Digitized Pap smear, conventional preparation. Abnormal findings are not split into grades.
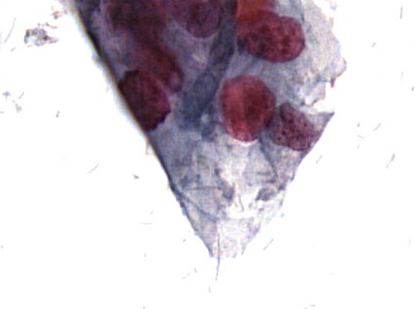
Seen here: epithelial cell abnormality.